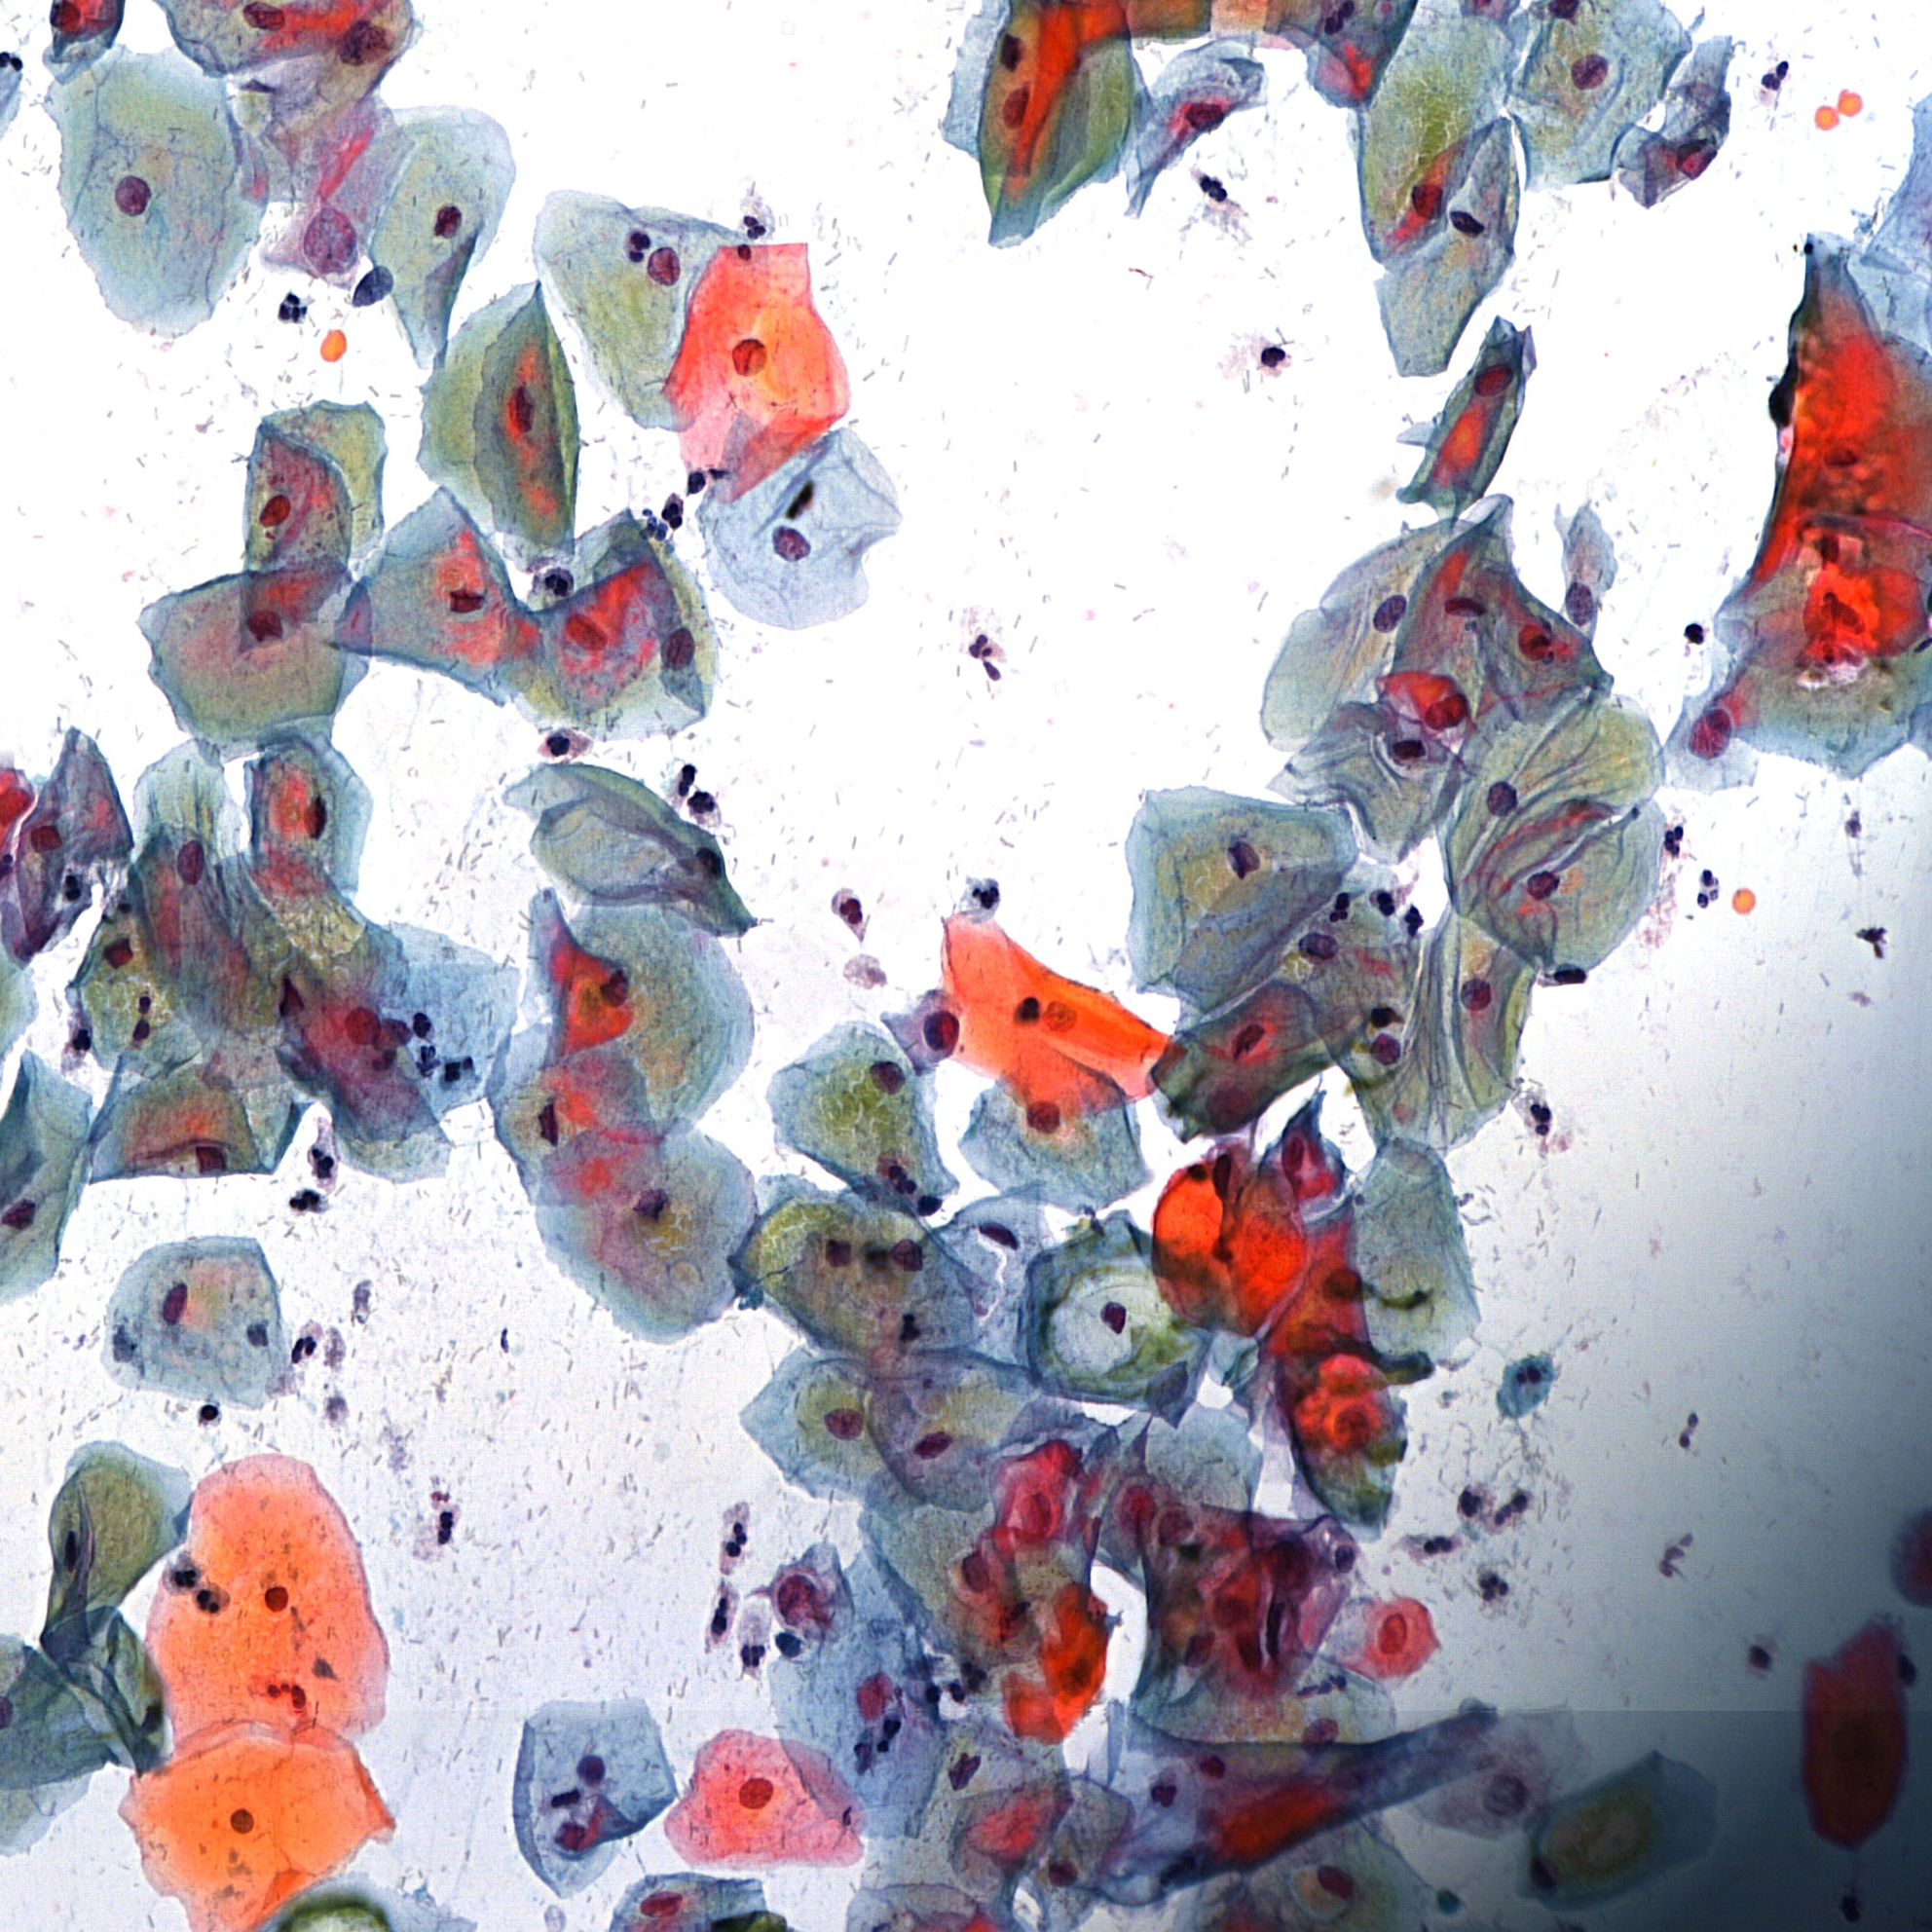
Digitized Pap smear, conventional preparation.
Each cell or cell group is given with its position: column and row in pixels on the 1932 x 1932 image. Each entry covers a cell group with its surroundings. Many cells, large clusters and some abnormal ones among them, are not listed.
Not interpretable at column 5, row 58
Normal, NILM at column 1651, row 112
Normal, NILM at column 464, row 178
Normal, NILM at column 613, row 222
Normal, NILM at column 781, row 432
Normal, NILM at column 315, row 468
Normal, NILM at column 649, row 554
Not interpretable at column 1922, row 721
Normal, NILM at column 623, row 842
Normal, NILM at column 1249, row 872
Normal, NILM at column 176, row 926
Normal, NILM at column 12, row 979
Normal, NILM at column 1059, row 1016
Normal, NILM at column 619, row 1189
Not interpretable at column 28, row 1215
Normal, NILM at column 204, row 1319
Normal, NILM at column 1040, row 1626
Not interpretable at column 38, row 1746
Not interpretable at column 1751, row 1847